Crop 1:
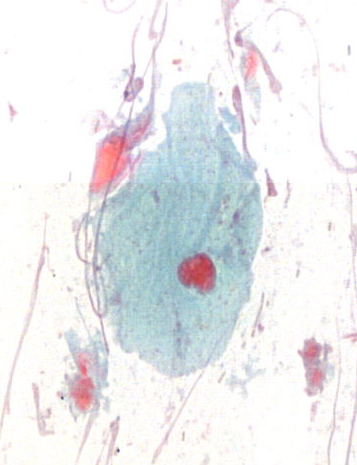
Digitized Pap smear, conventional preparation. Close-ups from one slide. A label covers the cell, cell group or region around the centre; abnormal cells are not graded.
Seen here: negative for intraepithelial lesion or malignancy (NILM).
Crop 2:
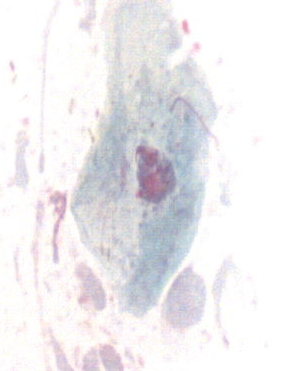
Read as abnormal epithelial cells.
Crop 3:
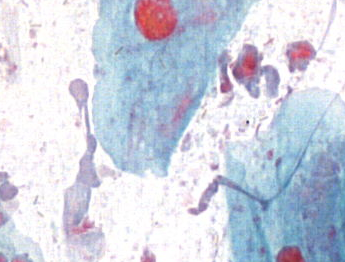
Negative for intraepithelial lesion or malignancy (NILM).